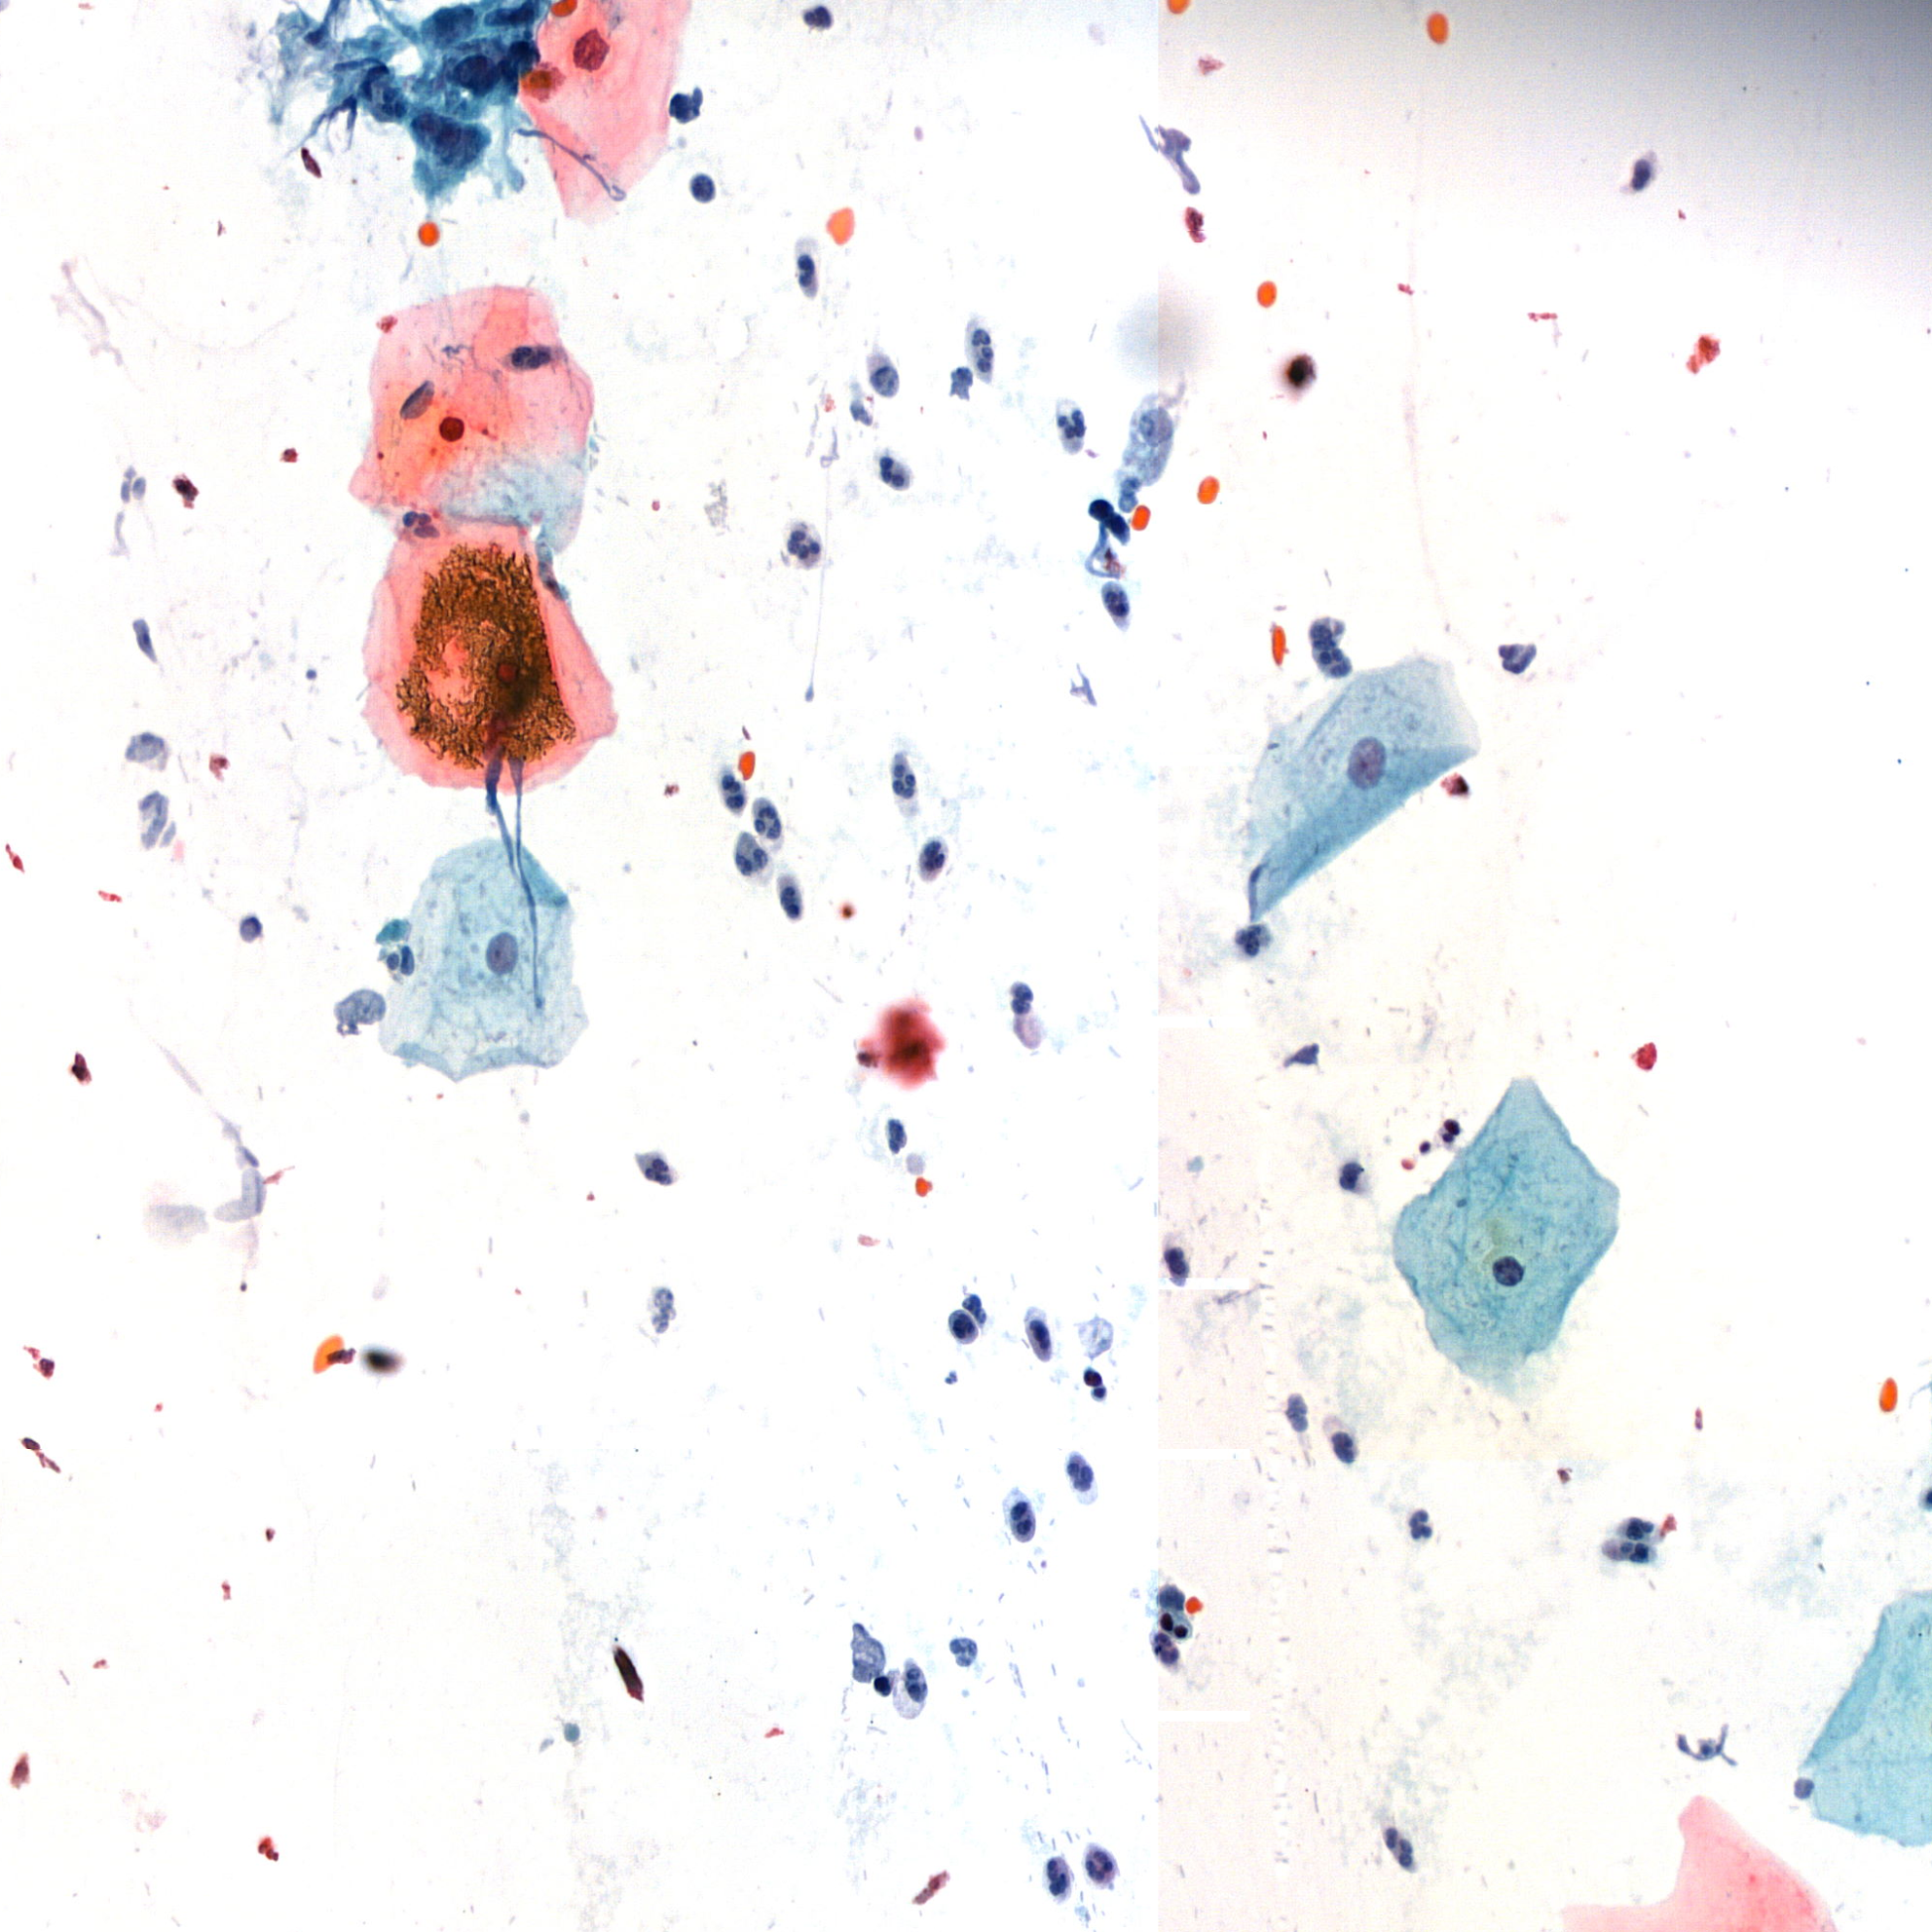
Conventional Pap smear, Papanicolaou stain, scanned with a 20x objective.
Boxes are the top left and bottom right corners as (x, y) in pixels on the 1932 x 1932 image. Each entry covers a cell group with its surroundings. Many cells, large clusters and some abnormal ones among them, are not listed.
1. Normal, NILM: (1303, 994), (1706, 1468)